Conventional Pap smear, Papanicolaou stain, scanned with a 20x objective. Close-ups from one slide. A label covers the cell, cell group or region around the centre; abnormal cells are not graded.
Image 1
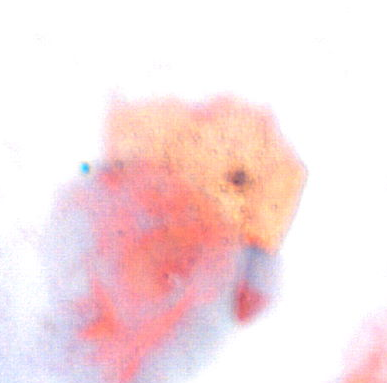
Seen here: not suitable for evaluation.
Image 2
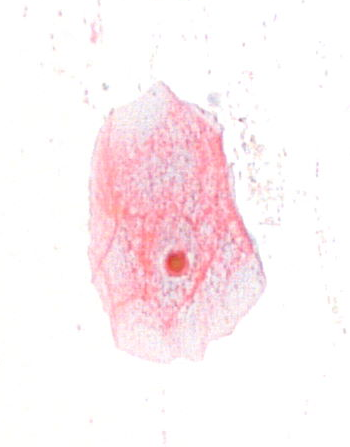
Interpretation: no epithelial abnormality (NILM).
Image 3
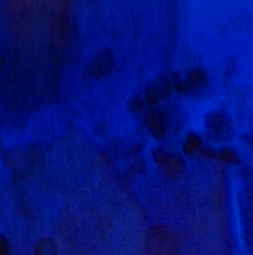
Classified as not suitable for evaluation.
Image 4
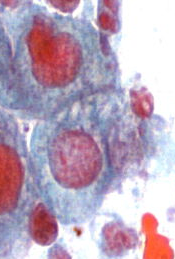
Classified as epithelial cell abnormality.